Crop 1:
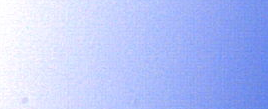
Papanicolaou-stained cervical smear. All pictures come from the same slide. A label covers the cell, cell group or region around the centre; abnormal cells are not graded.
Interpretation: not suitable for evaluation.
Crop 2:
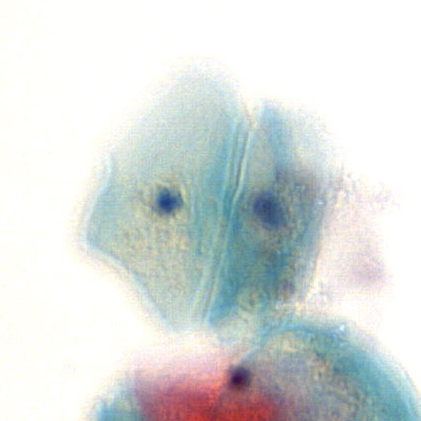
Read as not suitable for evaluation.
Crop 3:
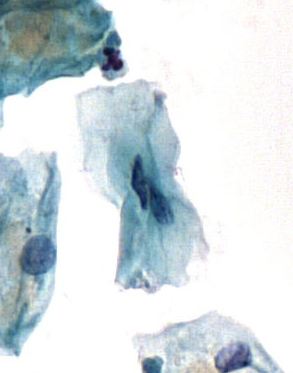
Classified as no epithelial abnormality (NILM).
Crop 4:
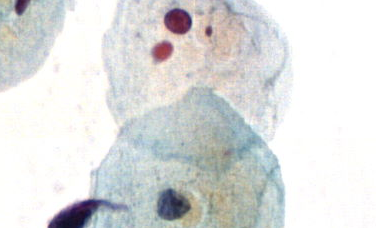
Interpretation: no epithelial abnormality (NILM).
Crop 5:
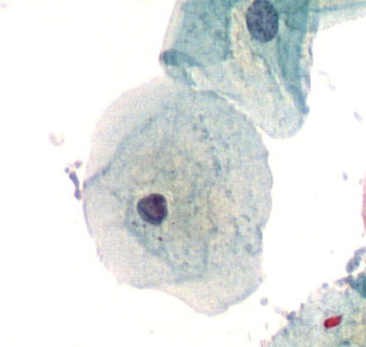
Classified as no epithelial abnormality (NILM).